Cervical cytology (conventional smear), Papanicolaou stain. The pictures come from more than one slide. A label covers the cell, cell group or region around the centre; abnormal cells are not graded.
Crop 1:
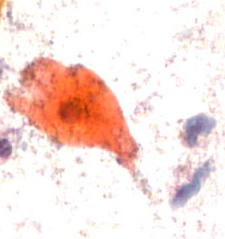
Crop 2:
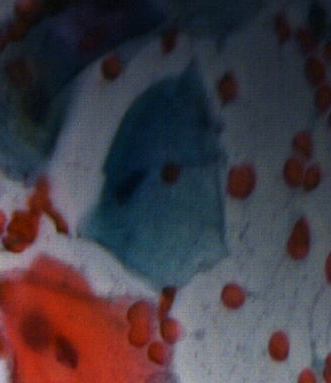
Crop 1: negative for intraepithelial lesion or malignancy (NILM)
Crop 2: negative for intraepithelial lesion or malignancy (NILM)